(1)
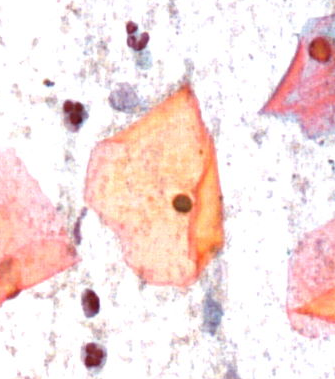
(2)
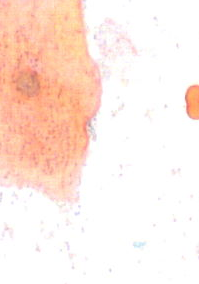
Digitized Pap smear, conventional preparation.
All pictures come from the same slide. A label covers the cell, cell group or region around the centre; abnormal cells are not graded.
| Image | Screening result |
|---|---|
| 1 | no epithelial abnormality (NILM) |
| 2 | not suitable for evaluation |